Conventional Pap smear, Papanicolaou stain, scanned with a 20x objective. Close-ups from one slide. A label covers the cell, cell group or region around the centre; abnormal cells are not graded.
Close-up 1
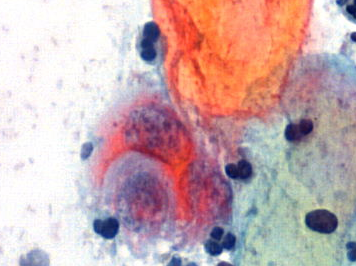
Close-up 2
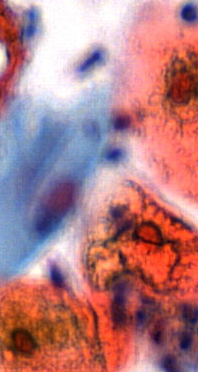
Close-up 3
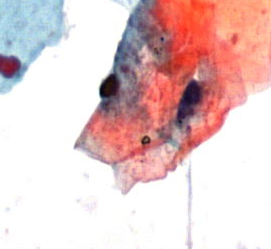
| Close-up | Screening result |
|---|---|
| 1 | not suitable for evaluation |
| 2 | not suitable for evaluation |
| 3 | normal cells (NILM) |